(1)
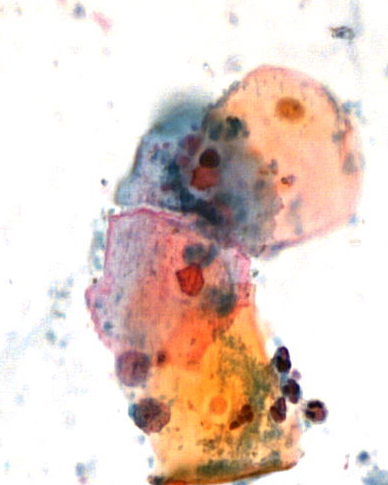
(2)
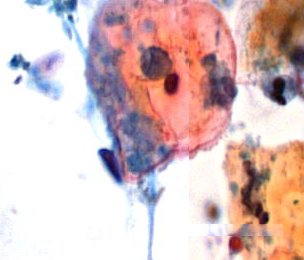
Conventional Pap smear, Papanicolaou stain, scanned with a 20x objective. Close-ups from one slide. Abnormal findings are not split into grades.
Image 1: normal, NILM
Image 2: normal, NILM